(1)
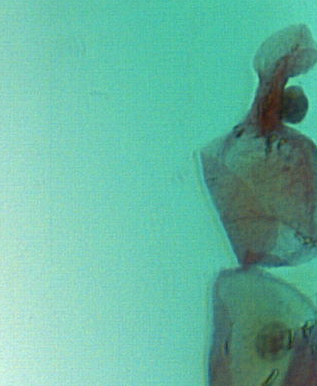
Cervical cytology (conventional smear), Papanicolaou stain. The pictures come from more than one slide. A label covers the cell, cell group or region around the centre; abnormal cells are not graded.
{"screening_result": "not interpretable"}
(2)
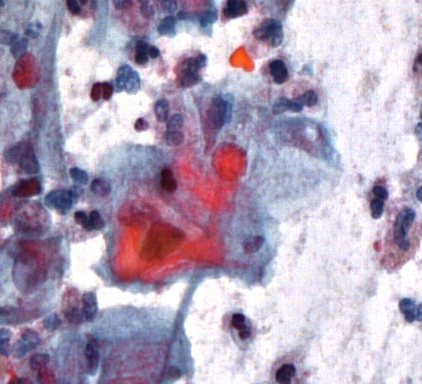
{"screening_result": "abnormal cells (epithelial cell abnormality)"}
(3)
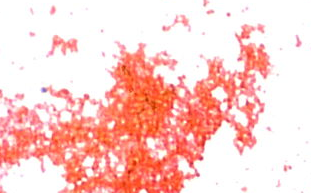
{"screening_result": "not interpretable"}
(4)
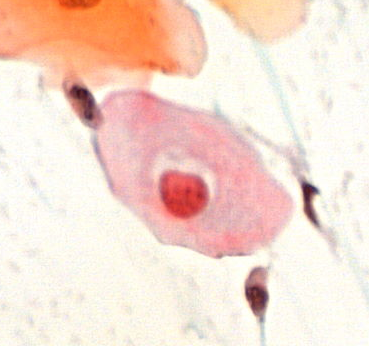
{"screening_result": "abnormal cells (epithelial cell abnormality)"}